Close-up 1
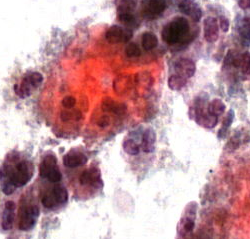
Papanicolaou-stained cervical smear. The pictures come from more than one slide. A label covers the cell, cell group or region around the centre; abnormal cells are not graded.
Interpretation: unsuitable for assessment.
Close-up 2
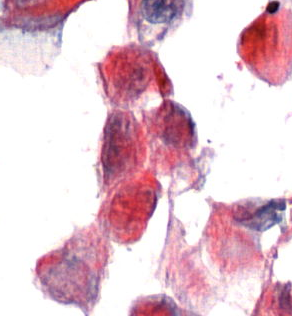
Classified as epithelial cell abnormality.